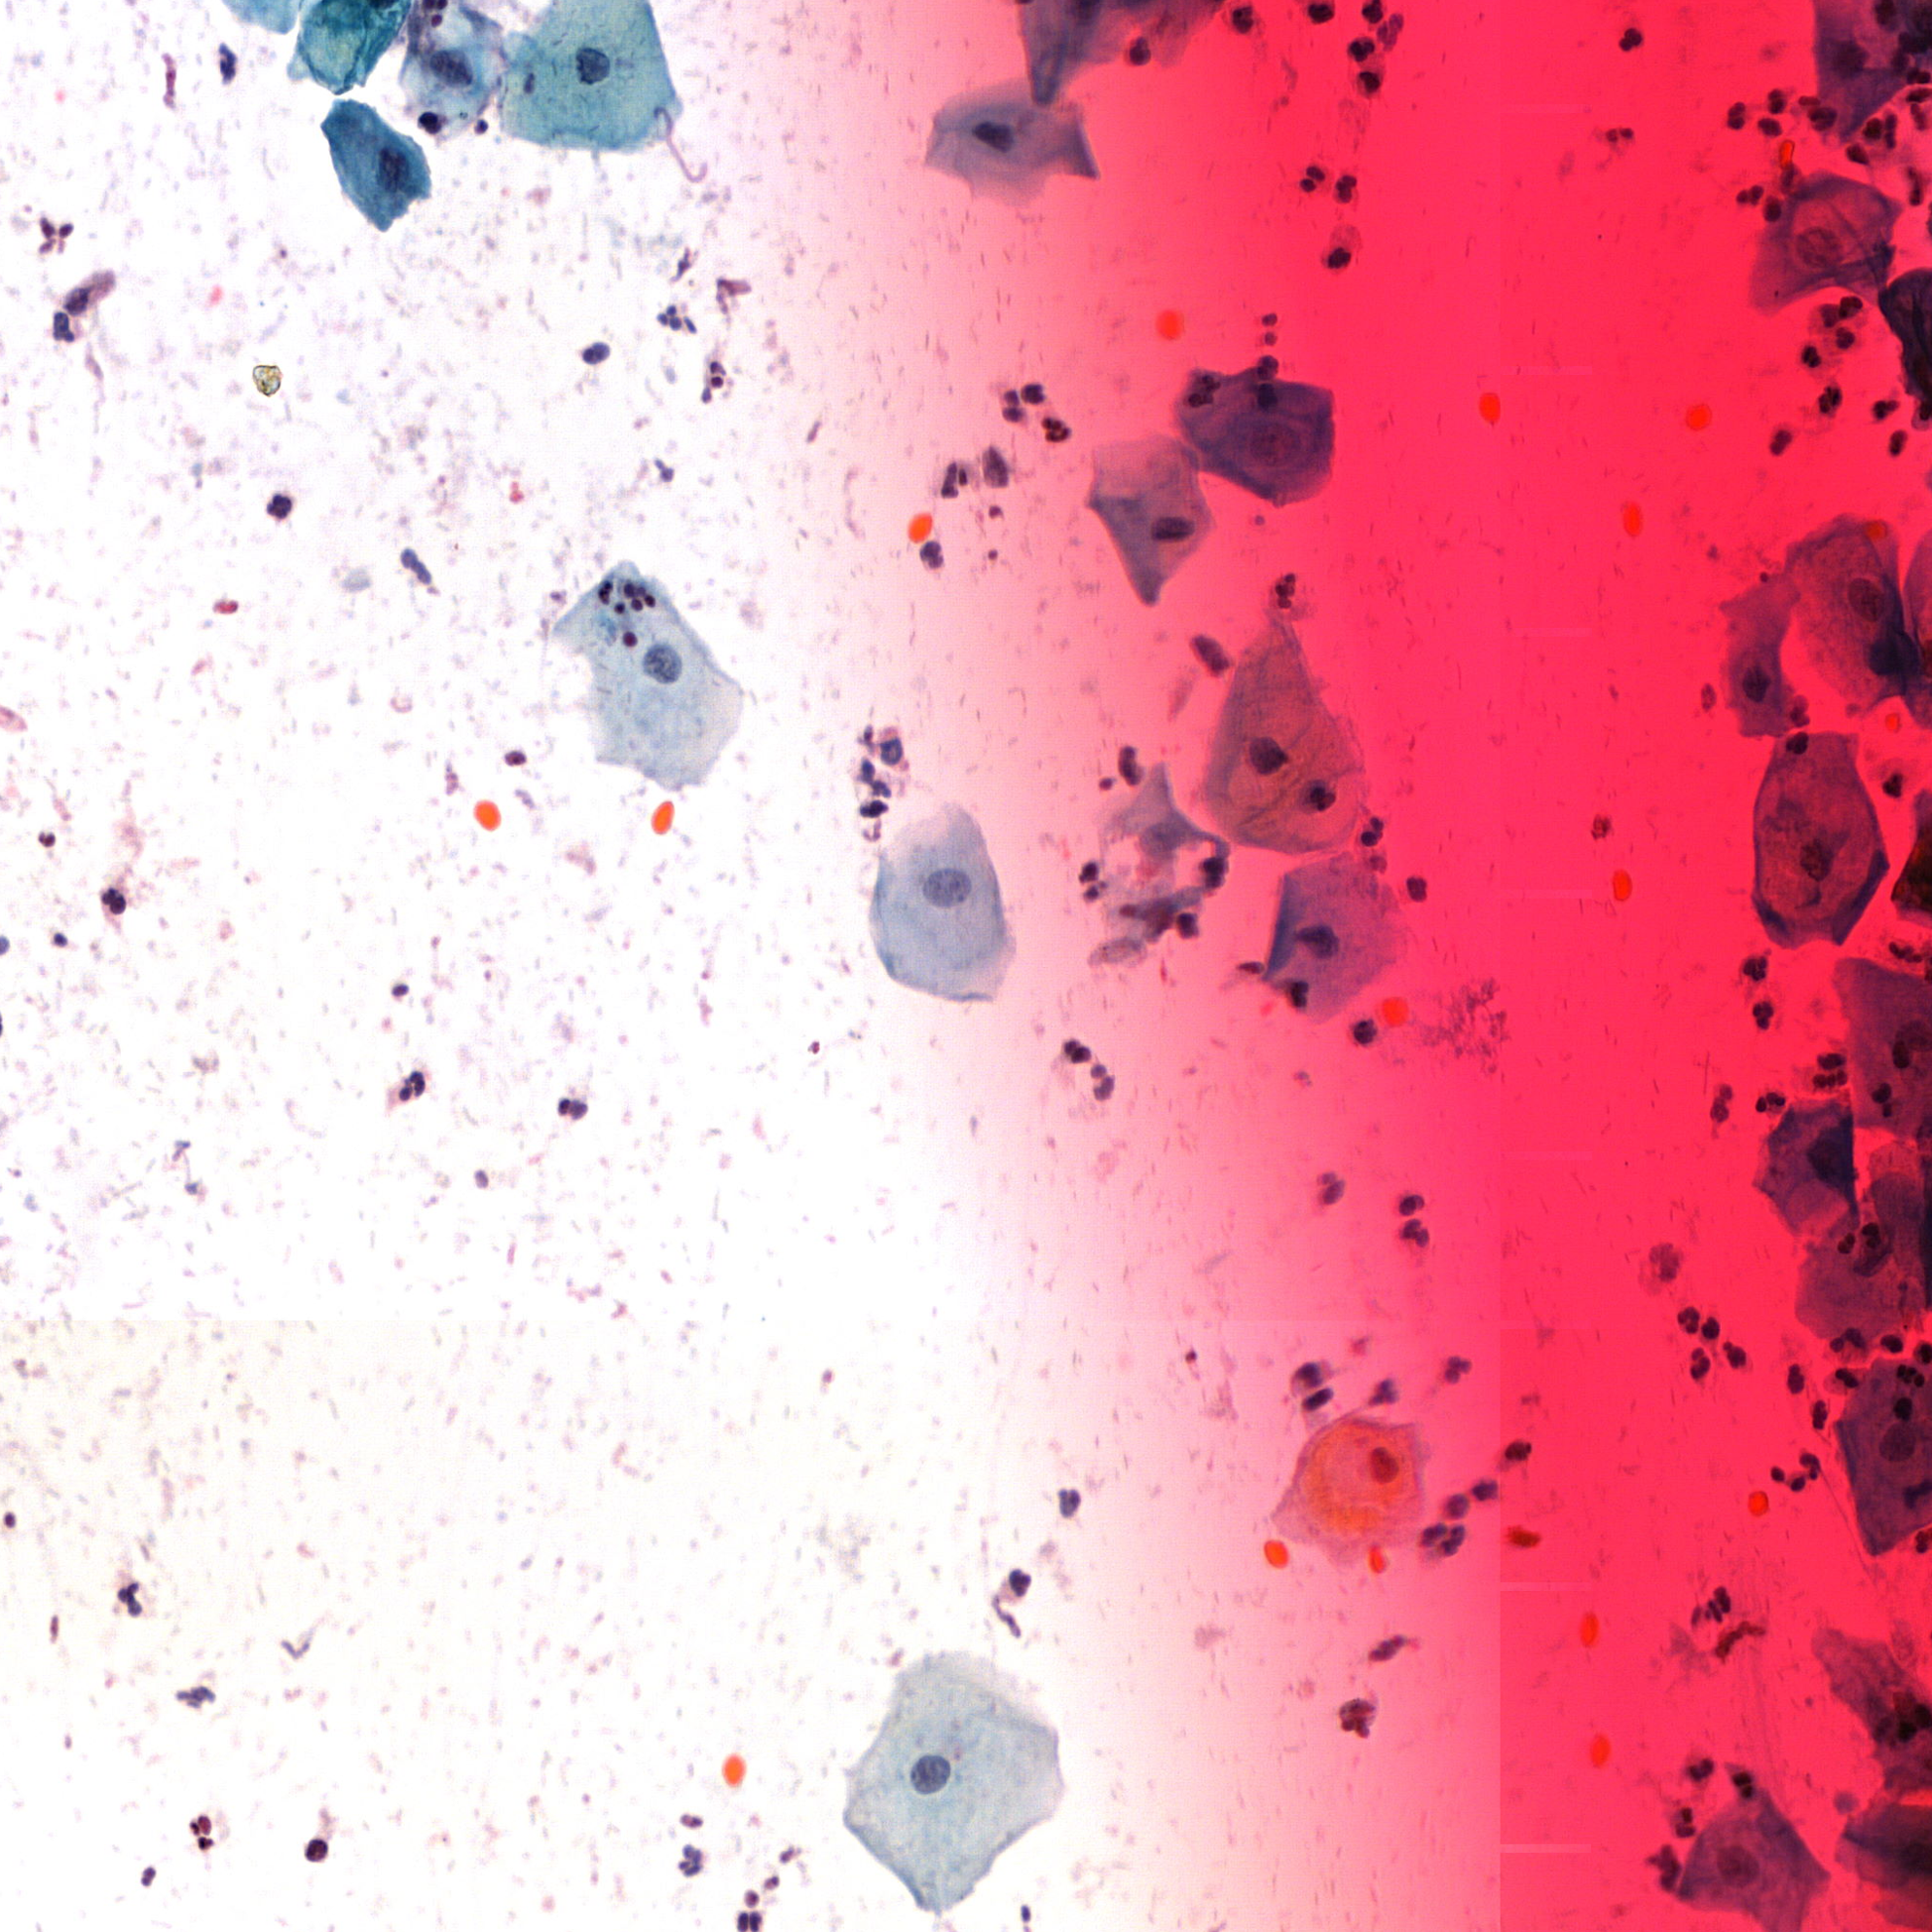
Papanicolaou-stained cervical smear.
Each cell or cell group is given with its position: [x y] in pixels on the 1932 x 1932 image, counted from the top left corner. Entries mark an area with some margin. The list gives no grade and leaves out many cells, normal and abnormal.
Abnormal epithelial cells: [381 167]
Normal cells (NILM): [652 678]; [947 905]; [954 1748]